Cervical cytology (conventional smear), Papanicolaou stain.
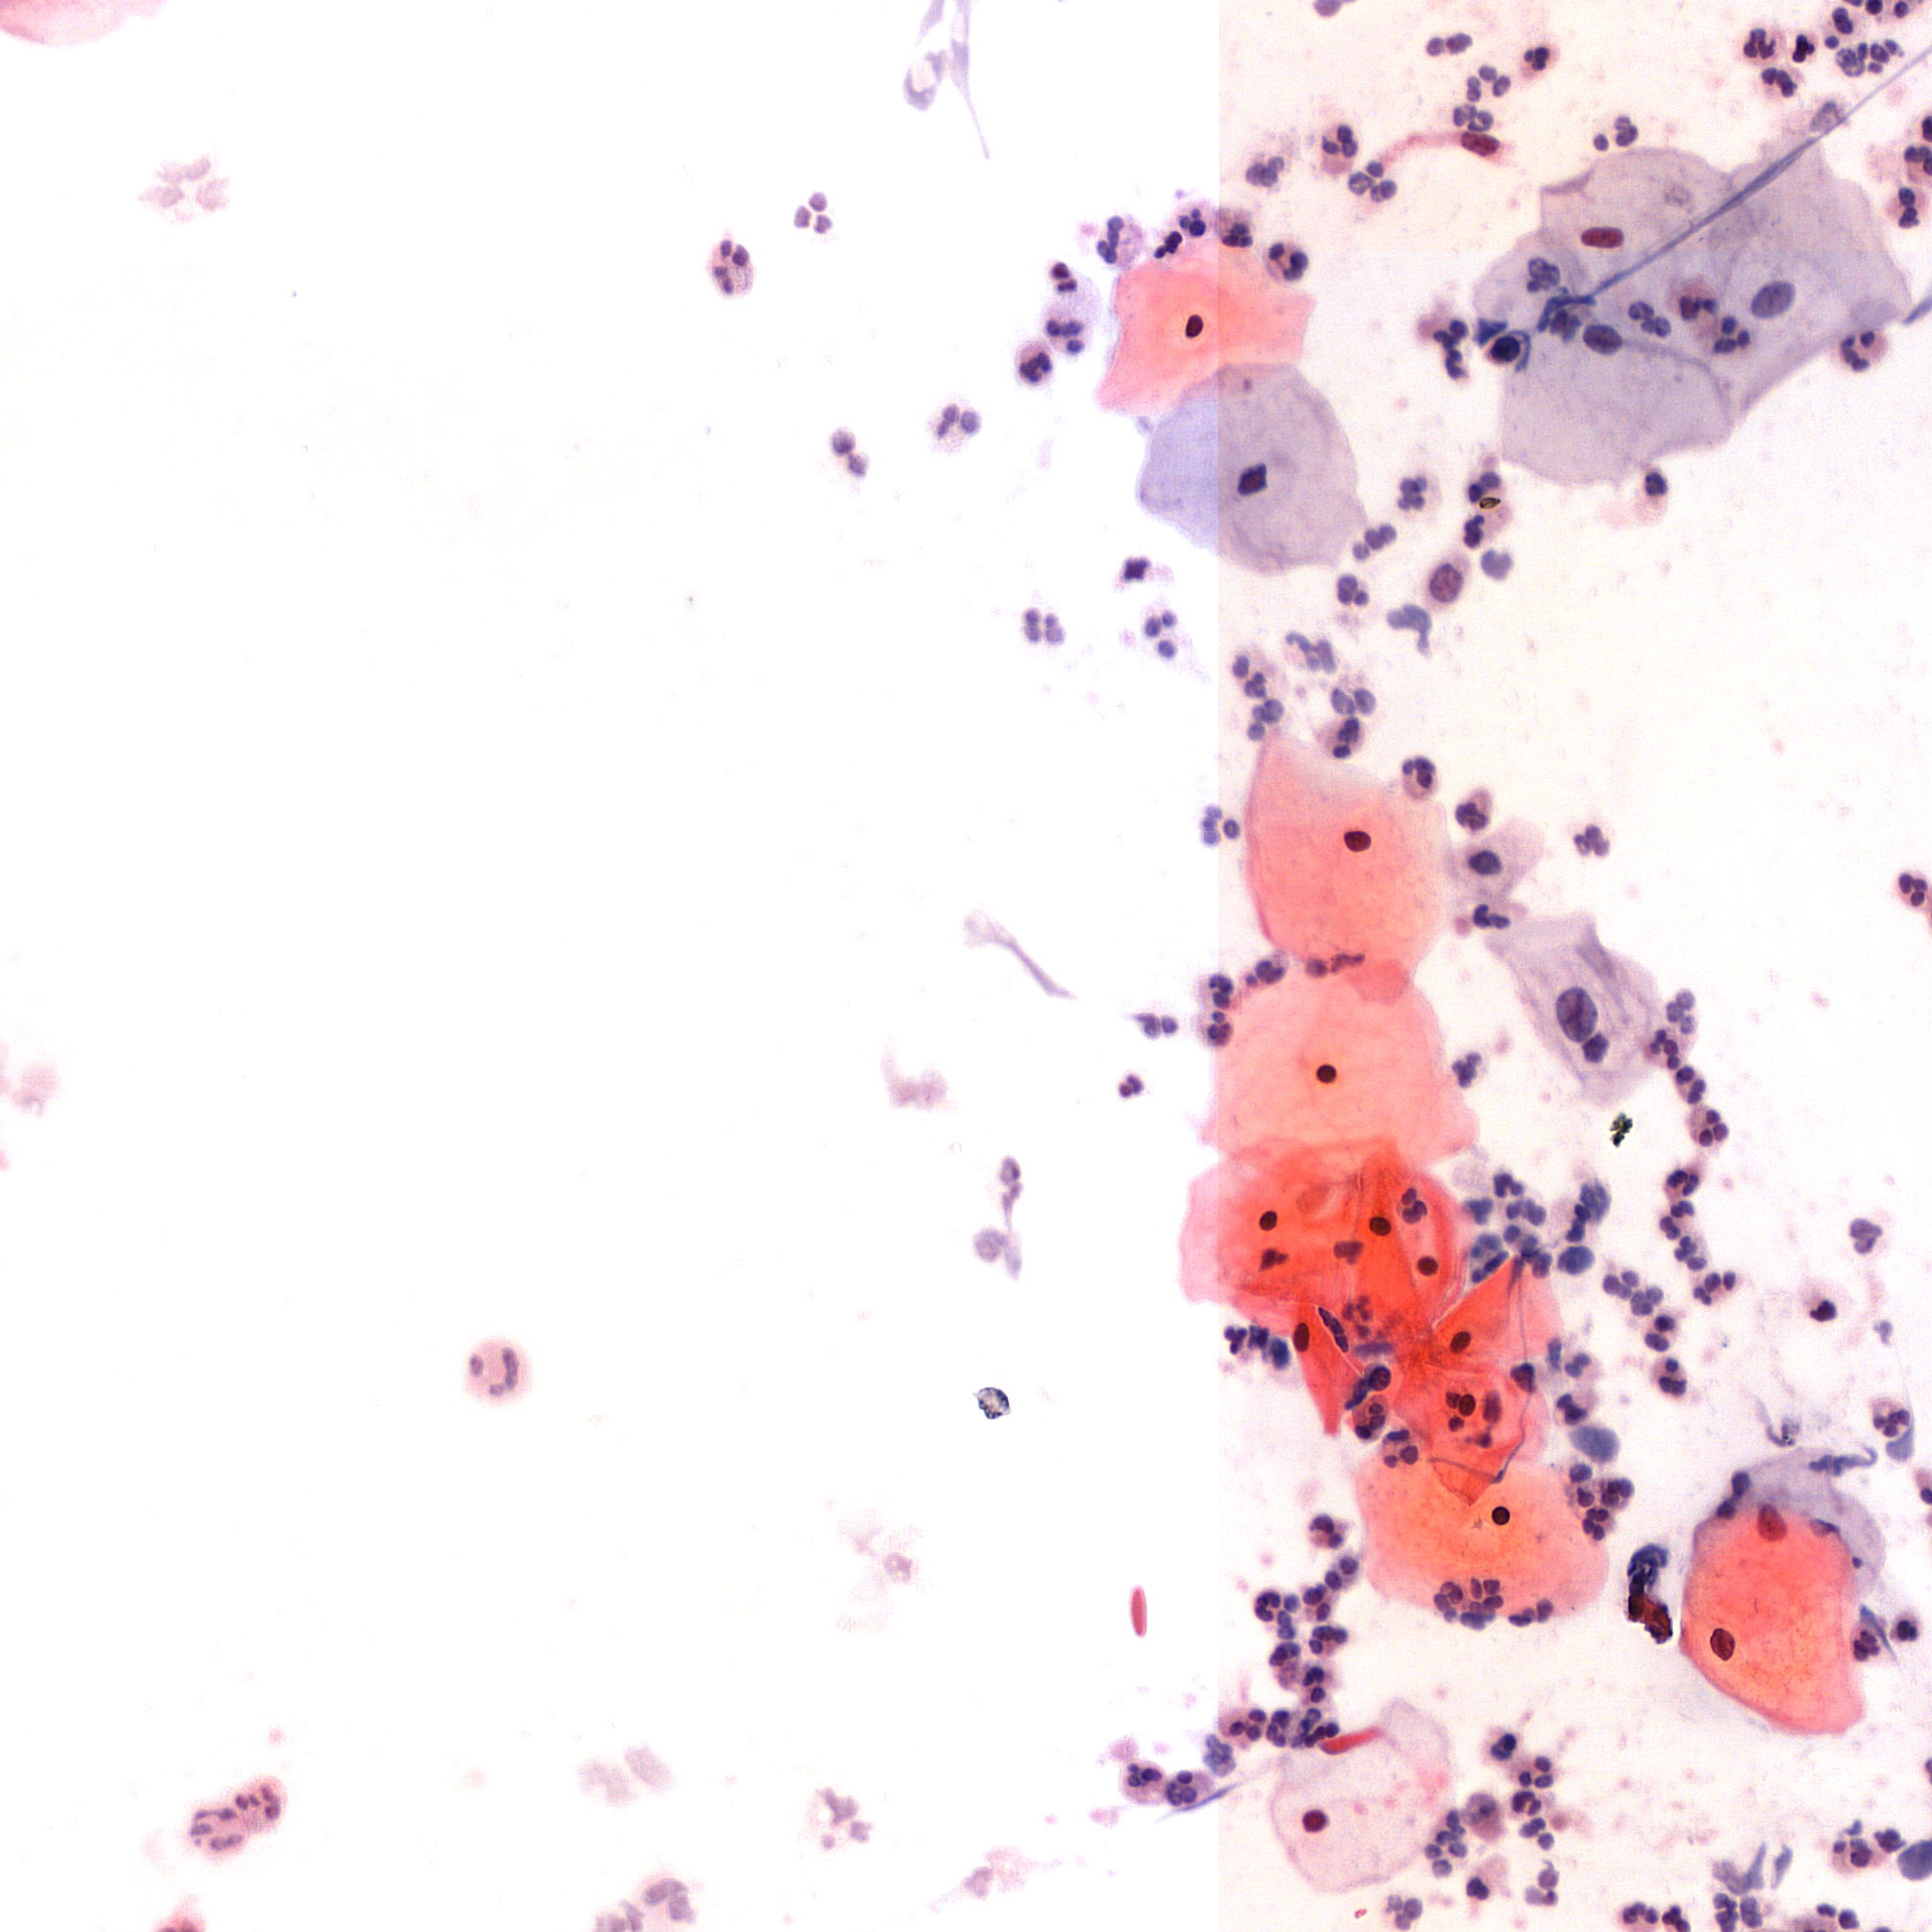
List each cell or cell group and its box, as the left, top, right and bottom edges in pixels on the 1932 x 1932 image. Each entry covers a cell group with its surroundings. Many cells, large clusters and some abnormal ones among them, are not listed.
- left=1423, top=834, right=1779, bottom=1190: abnormal epithelial cells